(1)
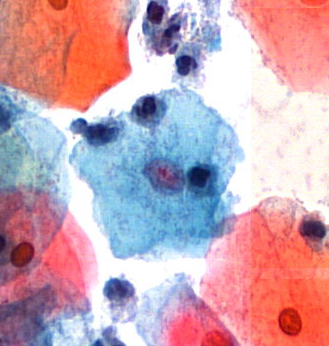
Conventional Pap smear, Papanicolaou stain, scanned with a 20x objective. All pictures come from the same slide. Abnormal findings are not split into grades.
Classified as normal, NILM.
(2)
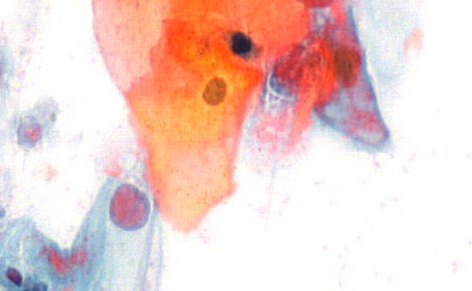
Normal, NILM.
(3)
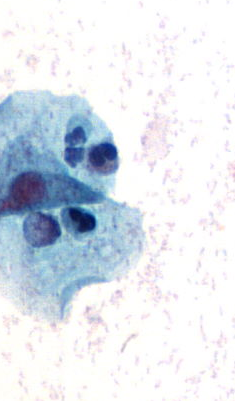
Classified as normal, NILM.
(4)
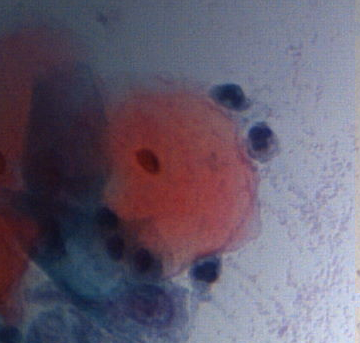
Interpretation: normal, NILM.
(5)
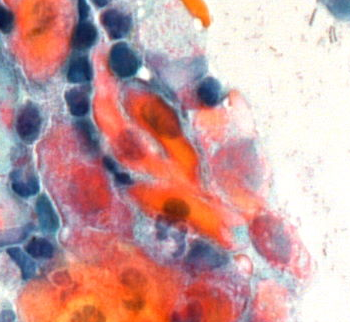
Read as epithelial cell abnormality.
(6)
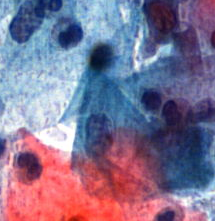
Interpretation: normal, NILM.